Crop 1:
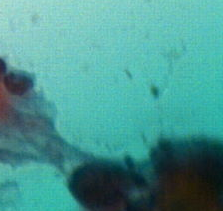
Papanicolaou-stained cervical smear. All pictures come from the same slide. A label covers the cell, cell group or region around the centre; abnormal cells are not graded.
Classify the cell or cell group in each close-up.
Seen here: unsuitable for assessment.
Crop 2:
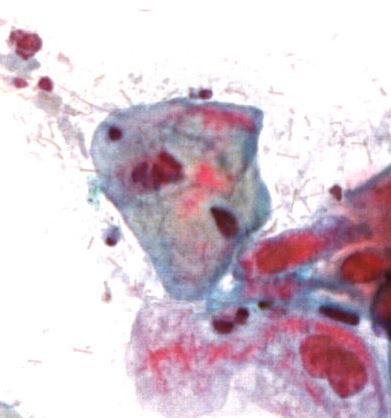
Interpretation: normal, NILM.
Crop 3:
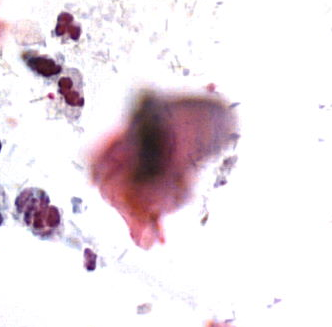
Interpretation: unsuitable for assessment.
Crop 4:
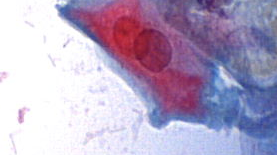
Interpretation: normal, NILM.
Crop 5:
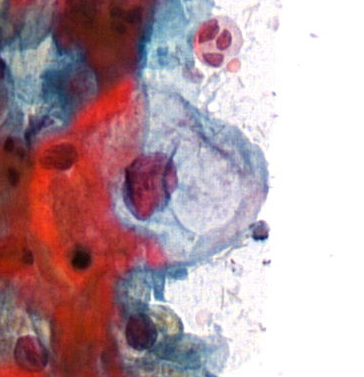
Seen here: abnormal cells (epithelial cell abnormality).